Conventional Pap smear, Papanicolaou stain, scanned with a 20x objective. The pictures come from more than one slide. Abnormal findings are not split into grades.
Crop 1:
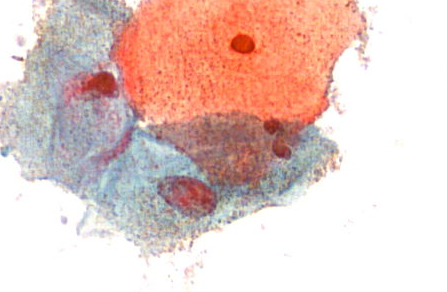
Screening result: abnormal cells (epithelial cell abnormality)
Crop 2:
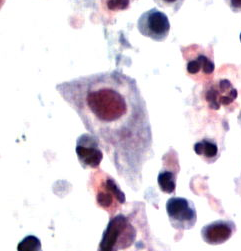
Screening result: abnormal cells (epithelial cell abnormality)